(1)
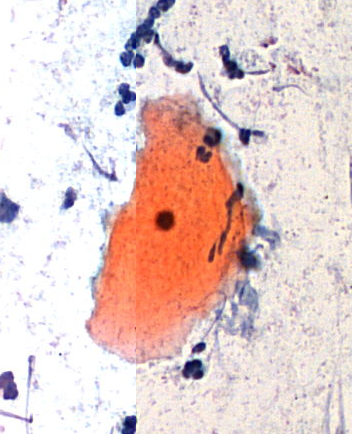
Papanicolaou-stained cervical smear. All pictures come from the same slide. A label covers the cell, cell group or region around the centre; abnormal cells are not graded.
{"screening_result": "normal cells (NILM)"}
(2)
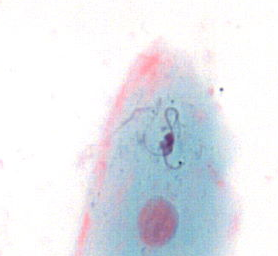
{"screening_result": "not interpretable"}
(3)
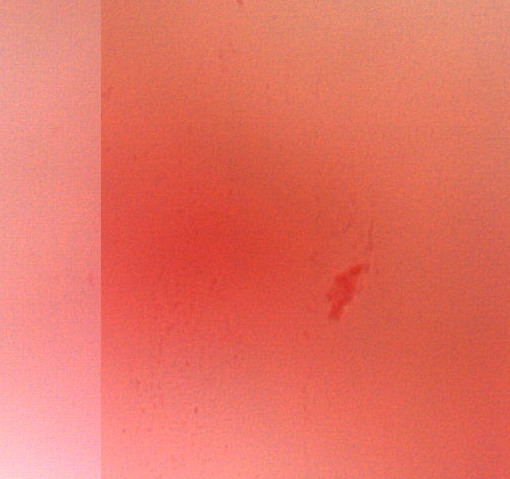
{"screening_result": "not interpretable"}
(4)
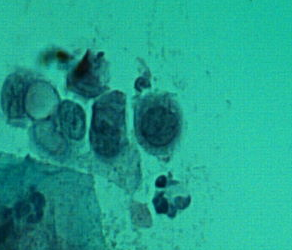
{"screening_result": "normal cells (NILM)"}
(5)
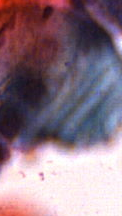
{"screening_result": "not interpretable"}
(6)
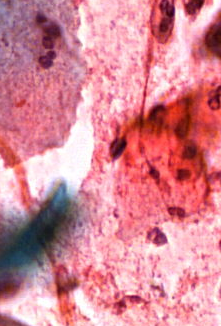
{"screening_result": "not interpretable"}